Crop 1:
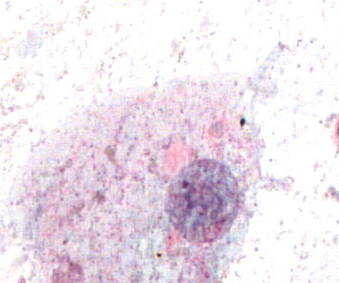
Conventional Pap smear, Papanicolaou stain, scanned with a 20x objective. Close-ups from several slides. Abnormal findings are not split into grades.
Abnormal epithelial cells.
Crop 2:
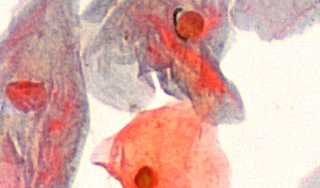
Not interpretable.
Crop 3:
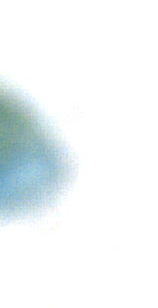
Read as not interpretable.
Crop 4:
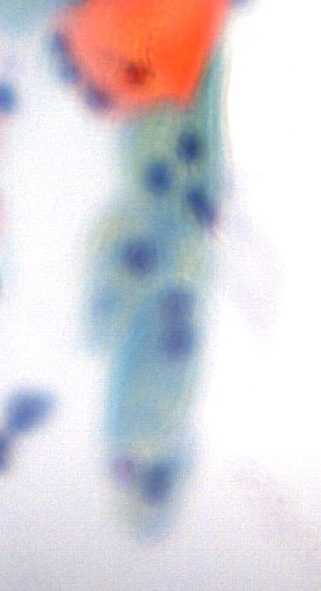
Not interpretable.